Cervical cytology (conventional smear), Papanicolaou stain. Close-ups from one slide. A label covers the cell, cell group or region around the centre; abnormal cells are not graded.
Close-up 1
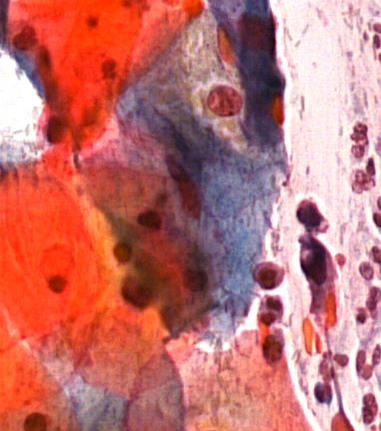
Screening result: normal cells (NILM)
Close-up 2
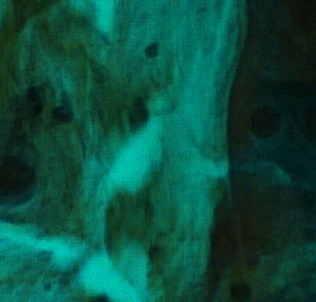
Screening result: unsuitable for assessment
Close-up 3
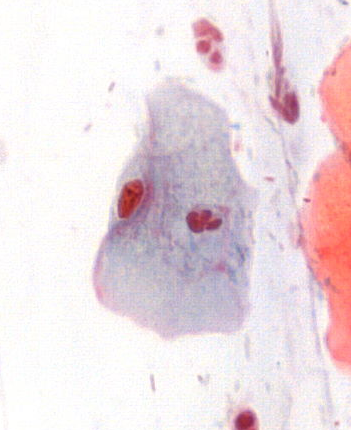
Screening result: normal cells (NILM)
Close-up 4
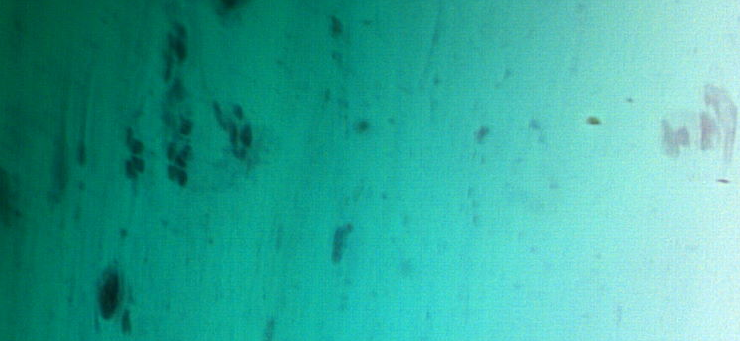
Screening result: unsuitable for assessment
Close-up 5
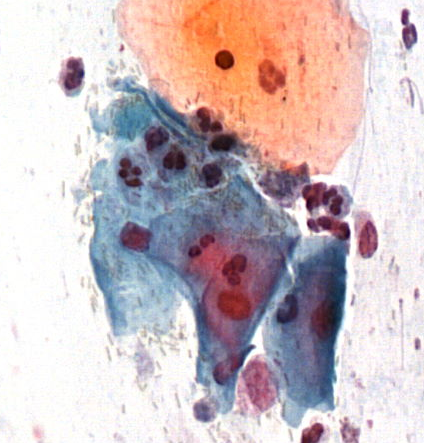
Screening result: normal cells (NILM)
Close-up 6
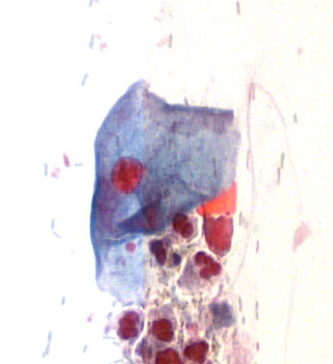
Screening result: normal cells (NILM)
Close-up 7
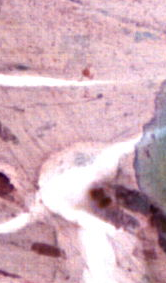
Screening result: unsuitable for assessment
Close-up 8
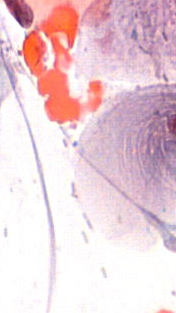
Screening result: unsuitable for assessment